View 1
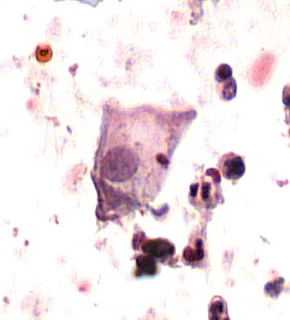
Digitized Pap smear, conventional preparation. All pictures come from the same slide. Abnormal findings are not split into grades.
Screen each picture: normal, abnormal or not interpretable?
Interpretation: normal, NILM.
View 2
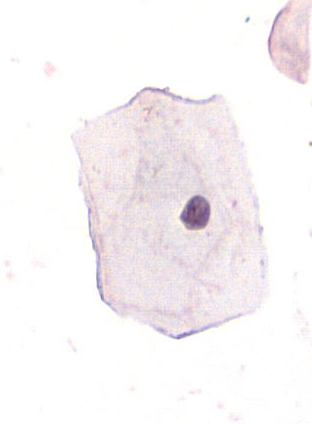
Interpretation: normal, NILM.
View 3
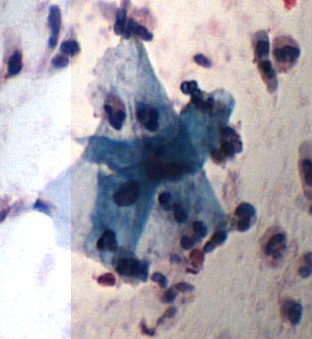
Normal, NILM.
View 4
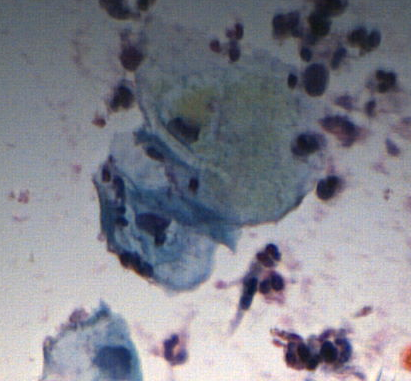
Seen here: normal, NILM.